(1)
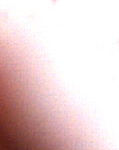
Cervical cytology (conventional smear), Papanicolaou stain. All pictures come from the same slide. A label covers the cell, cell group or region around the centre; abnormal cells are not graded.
Not interpretable.
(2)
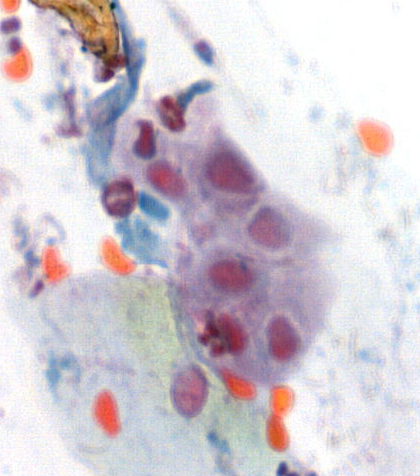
Not interpretable.
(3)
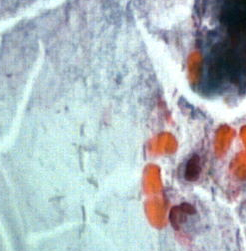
Read as not interpretable.
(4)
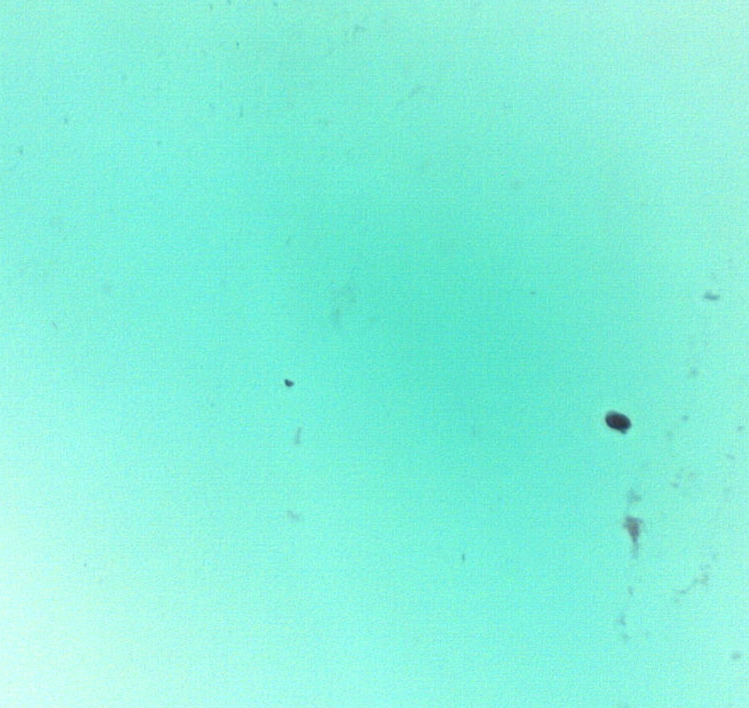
Seen here: not interpretable.
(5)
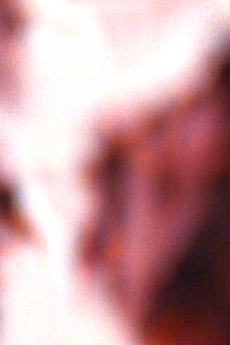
Read as not interpretable.